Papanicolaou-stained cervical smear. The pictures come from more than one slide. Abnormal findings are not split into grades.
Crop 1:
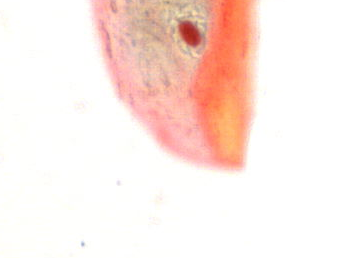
Classified as not suitable for evaluation.
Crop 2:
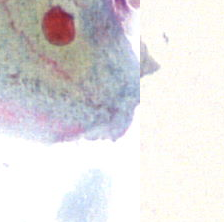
Read as not suitable for evaluation.
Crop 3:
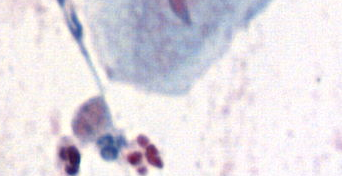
Not suitable for evaluation.
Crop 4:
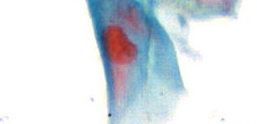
Classified as normal cells (NILM).